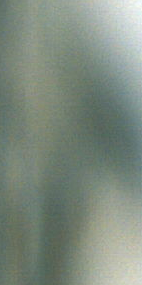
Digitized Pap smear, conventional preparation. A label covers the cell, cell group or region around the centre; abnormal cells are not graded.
{"screening_result": "not interpretable"}